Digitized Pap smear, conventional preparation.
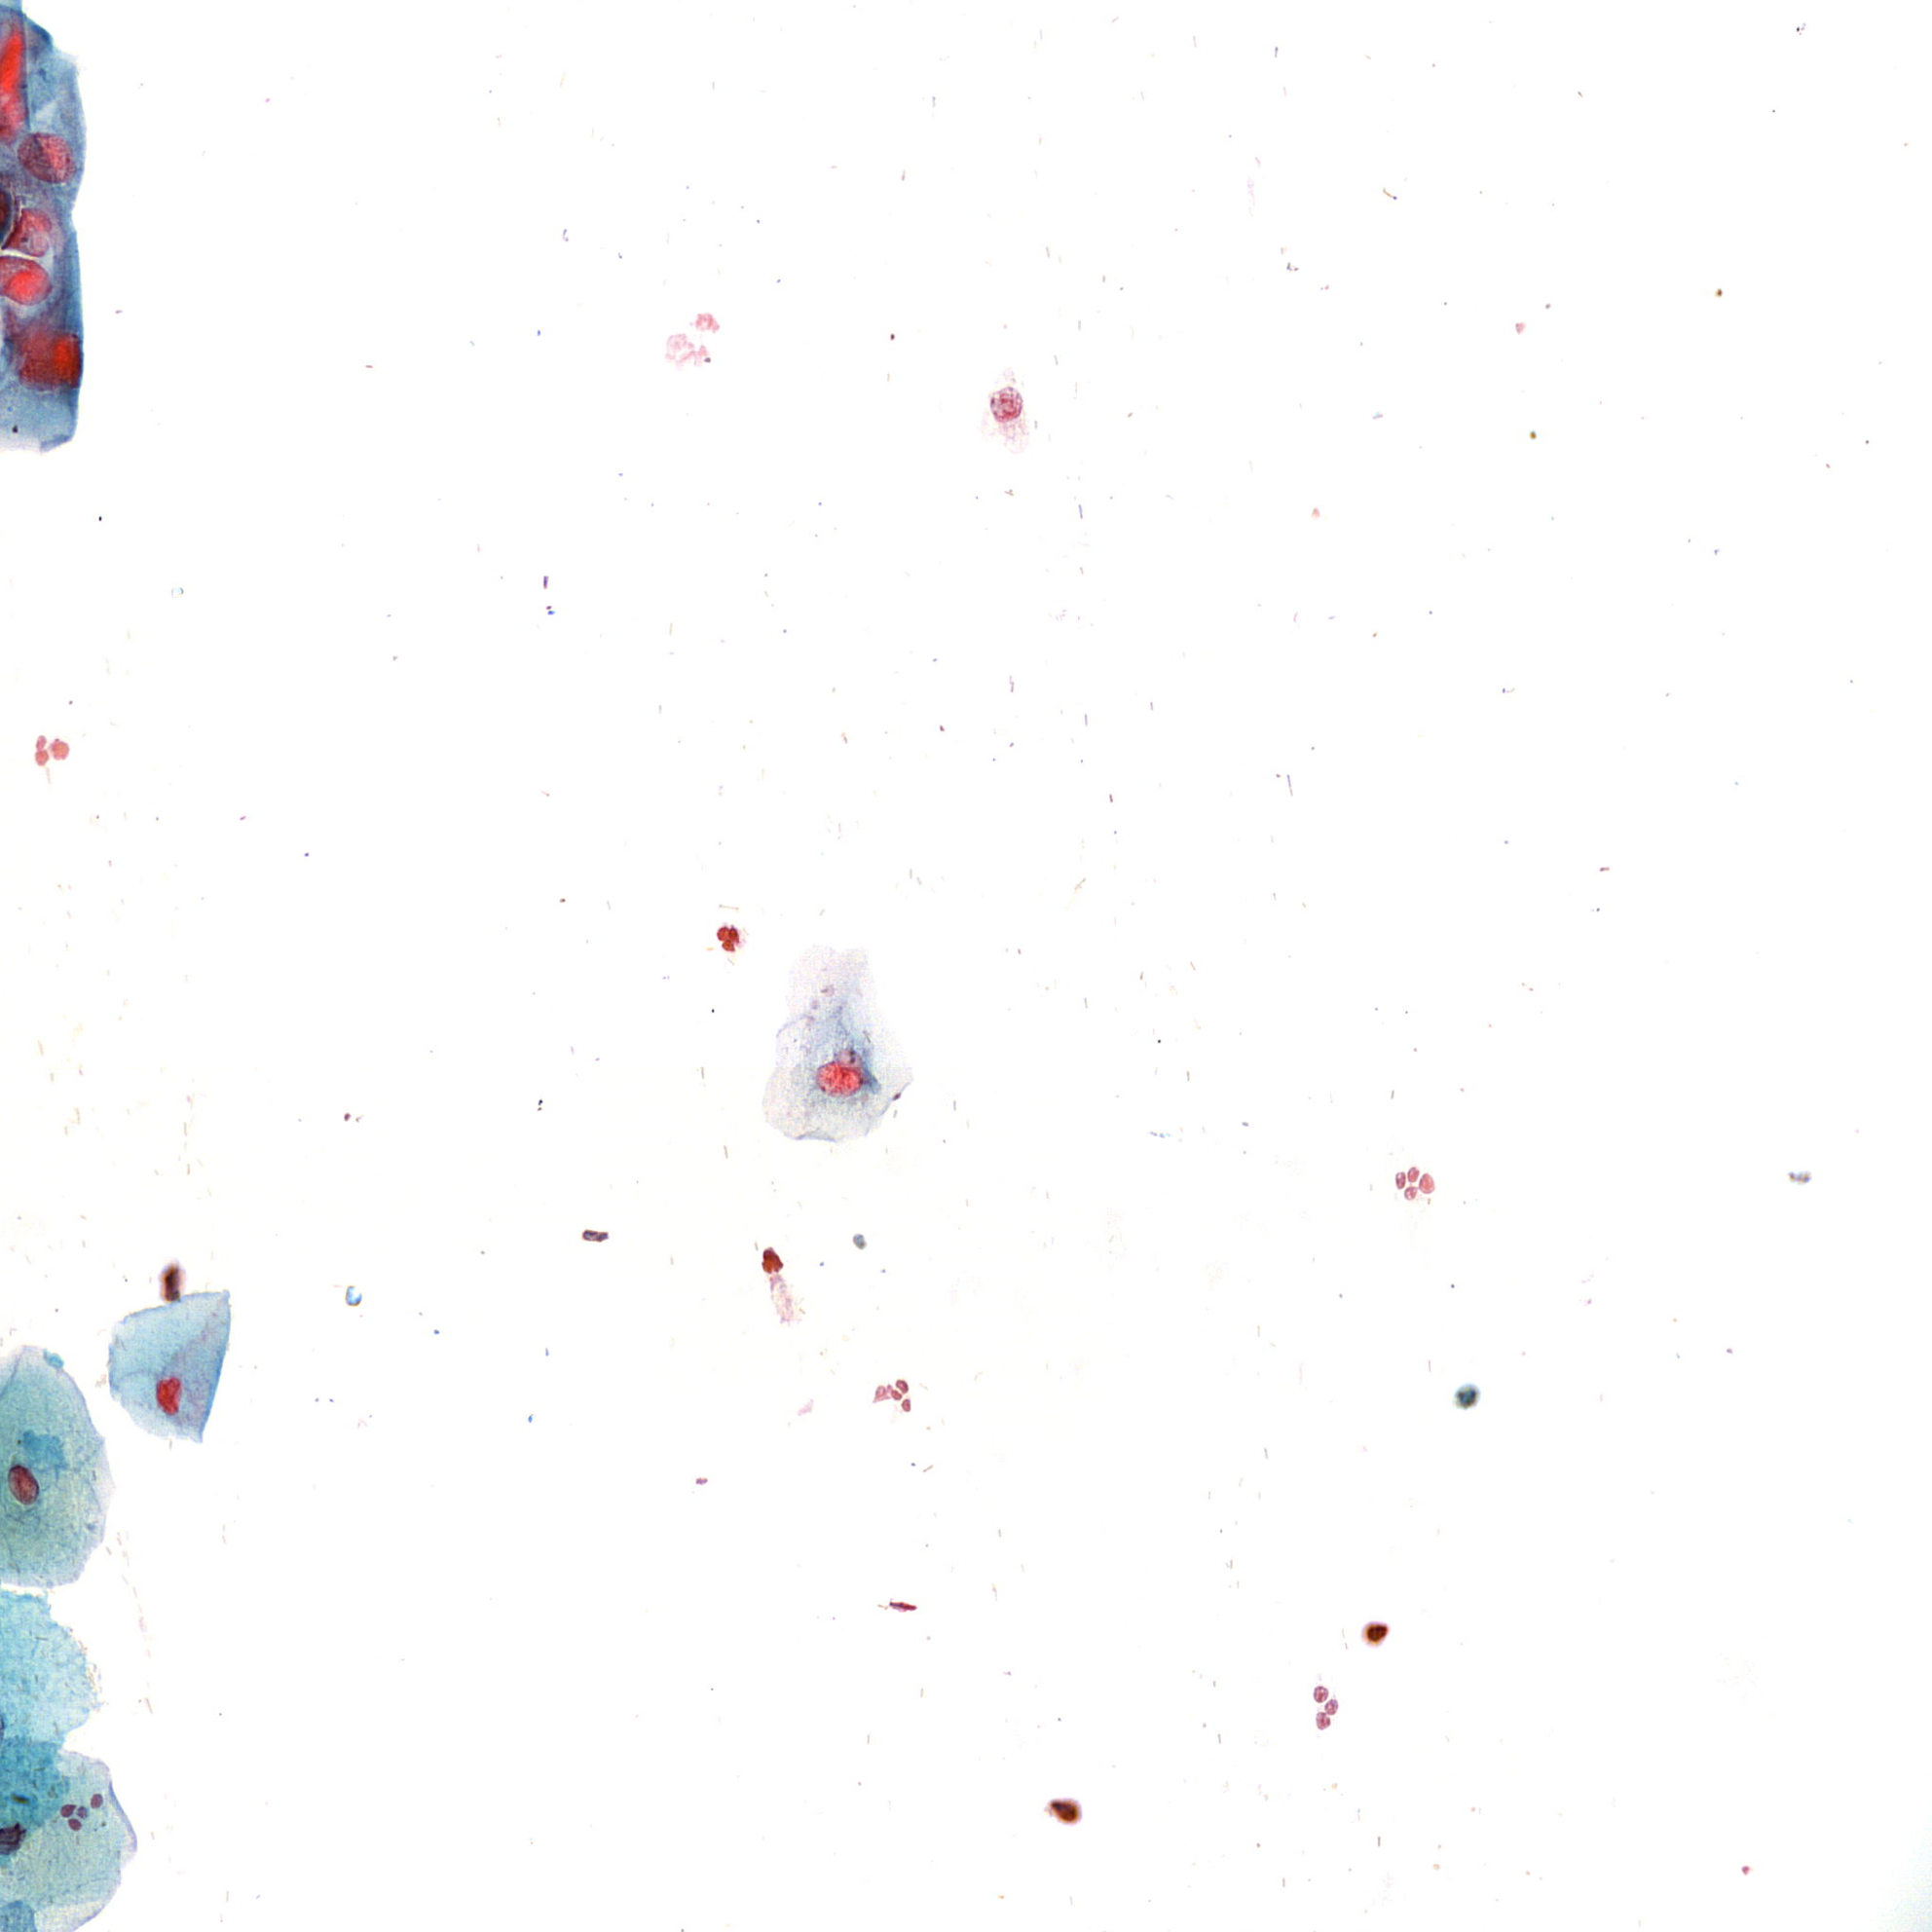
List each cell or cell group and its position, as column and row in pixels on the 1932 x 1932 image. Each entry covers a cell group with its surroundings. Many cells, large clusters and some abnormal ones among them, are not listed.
Abnormal cells (epithelial cell abnormality): column 33, row 124
No epithelial abnormality (NILM): column 164, row 1352; column 43, row 1467; column 59, row 1714